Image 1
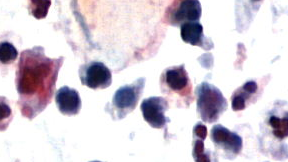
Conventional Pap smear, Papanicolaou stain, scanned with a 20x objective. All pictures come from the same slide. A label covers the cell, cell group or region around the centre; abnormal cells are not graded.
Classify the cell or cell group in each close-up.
Seen here: abnormal cells (epithelial cell abnormality).
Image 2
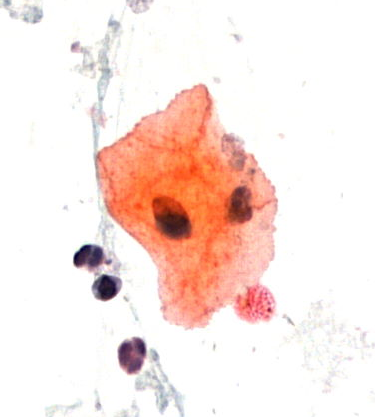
Interpretation: abnormal cells (epithelial cell abnormality).
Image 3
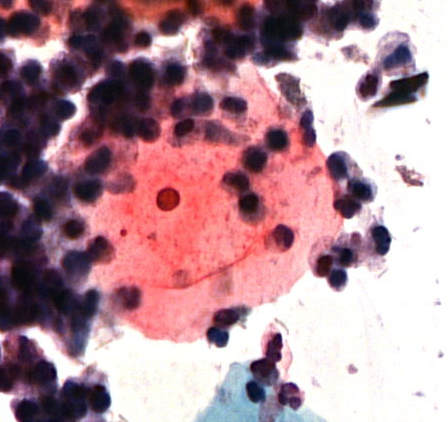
Classified as negative for intraepithelial lesion or malignancy (NILM).
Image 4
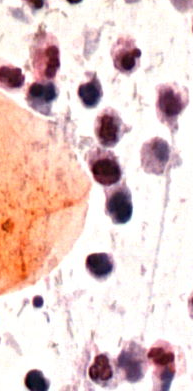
Seen here: negative for intraepithelial lesion or malignancy (NILM).
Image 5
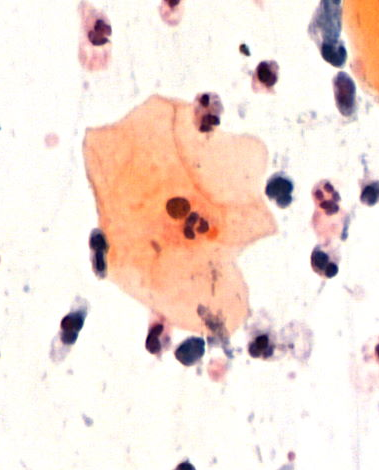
Seen here: negative for intraepithelial lesion or malignancy (NILM).
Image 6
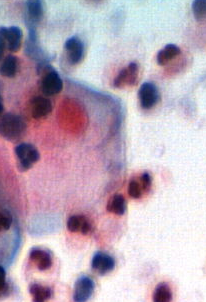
Negative for intraepithelial lesion or malignancy (NILM).